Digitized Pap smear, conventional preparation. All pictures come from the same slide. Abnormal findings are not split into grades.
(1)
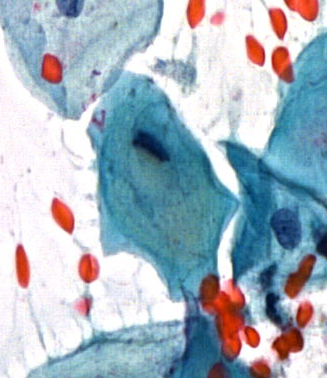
{"screening_result": "normal cells (NILM)"}
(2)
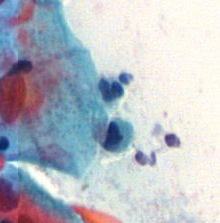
{"screening_result": "abnormal cells (epithelial cell abnormality)"}
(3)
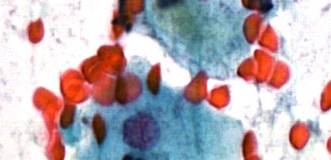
{"screening_result": "normal cells (NILM)"}
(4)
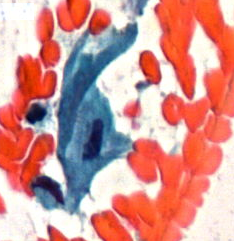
{"screening_result": "abnormal cells (epithelial cell abnormality)"}
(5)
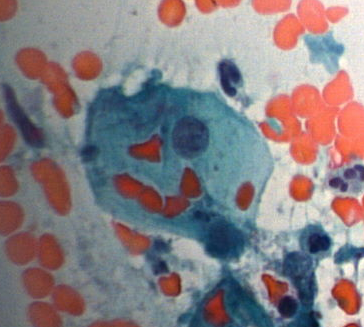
{"screening_result": "normal cells (NILM)"}